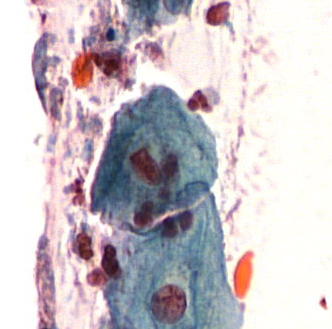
Cervical cytology (conventional smear), Papanicolaou stain.
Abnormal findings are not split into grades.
Screening result: normal, NILM